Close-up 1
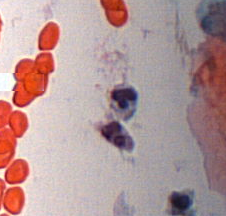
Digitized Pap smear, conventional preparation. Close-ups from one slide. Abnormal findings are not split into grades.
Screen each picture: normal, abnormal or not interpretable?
Interpretation: unsuitable for assessment.
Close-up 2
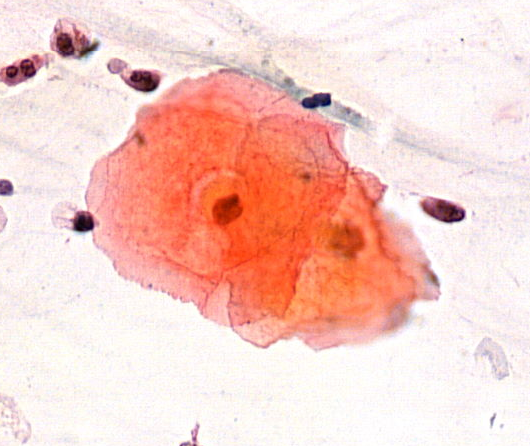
Classified as no epithelial abnormality (NILM).
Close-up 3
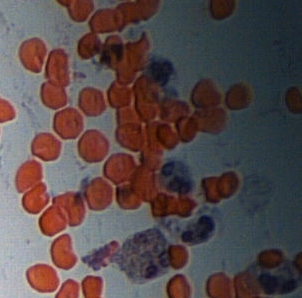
Unsuitable for assessment.
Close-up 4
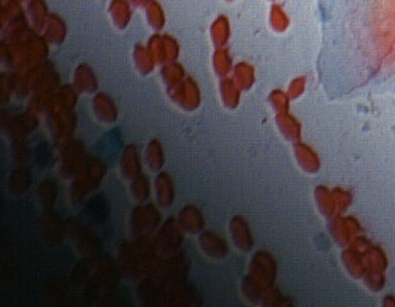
Read as unsuitable for assessment.